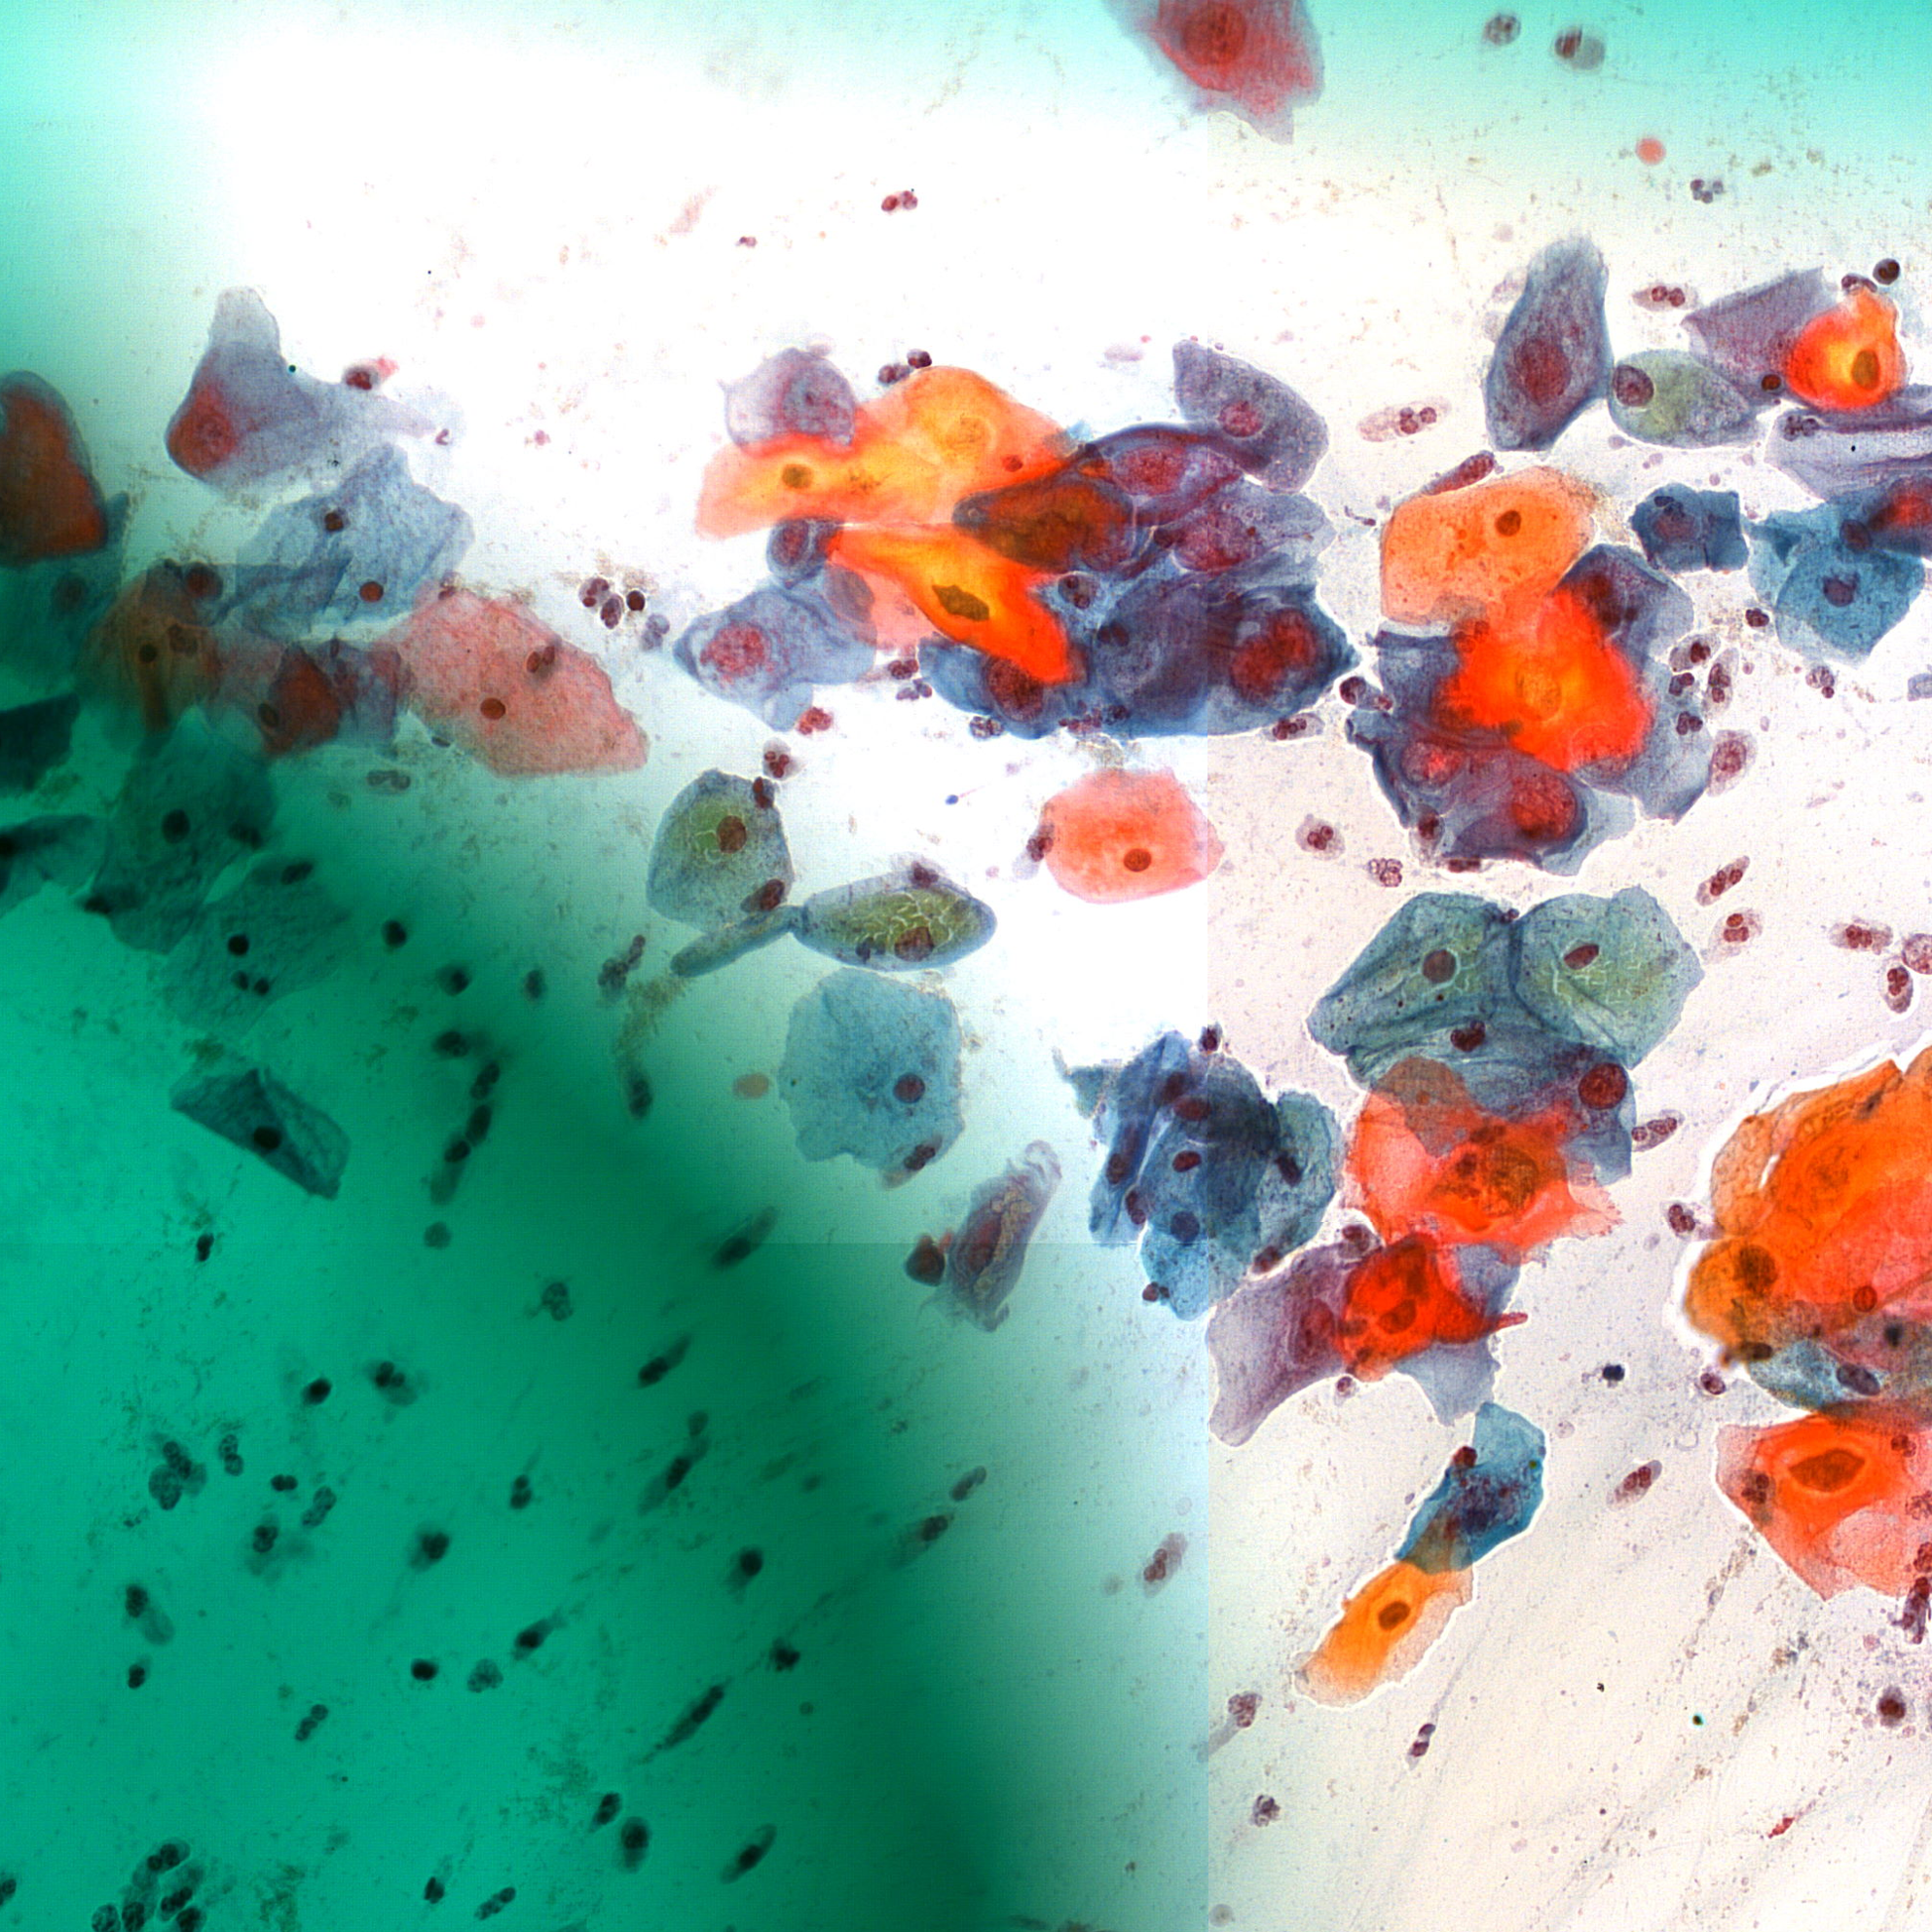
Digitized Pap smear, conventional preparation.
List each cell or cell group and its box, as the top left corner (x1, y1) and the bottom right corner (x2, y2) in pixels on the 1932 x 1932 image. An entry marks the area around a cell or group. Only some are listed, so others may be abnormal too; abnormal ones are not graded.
Epithelial cell abnormality: x1=1068, y1=0, x2=1390, y2=181; x1=643, y1=473, x2=955, y2=815; x1=1227, y1=800, x2=1791, y2=1157; x1=1627, y1=1317, x2=1931, y2=1683